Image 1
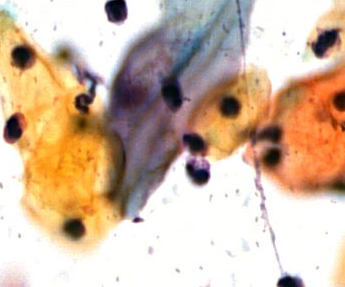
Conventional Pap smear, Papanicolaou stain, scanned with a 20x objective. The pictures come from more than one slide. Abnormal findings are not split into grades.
Interpretation: negative for intraepithelial lesion or malignancy (NILM).
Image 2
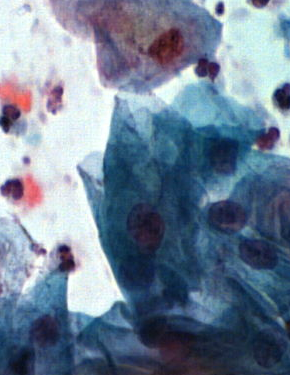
Interpretation: epithelial cell abnormality.
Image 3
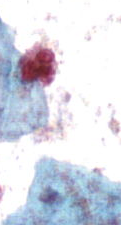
Interpretation: not suitable for evaluation.
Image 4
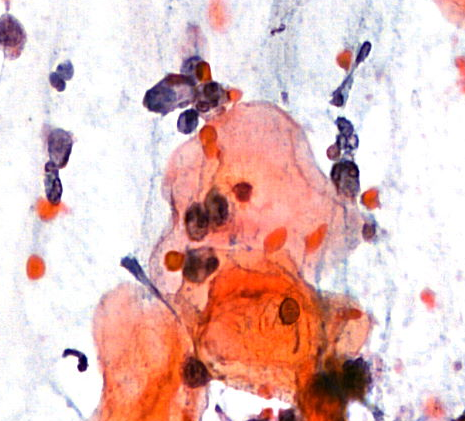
Seen here: negative for intraepithelial lesion or malignancy (NILM).
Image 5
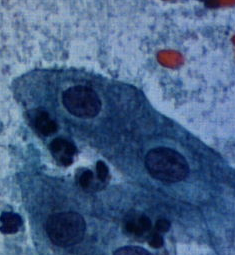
Epithelial cell abnormality.